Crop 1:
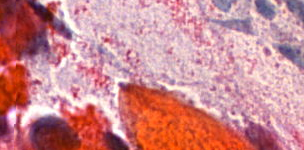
Papanicolaou-stained cervical smear.
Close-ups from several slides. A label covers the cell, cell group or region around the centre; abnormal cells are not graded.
Read as not suitable for evaluation.
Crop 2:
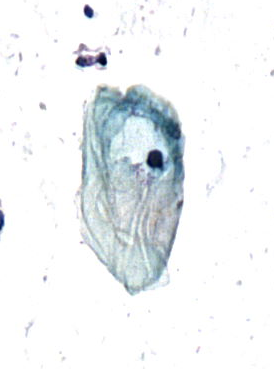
Normal, NILM.